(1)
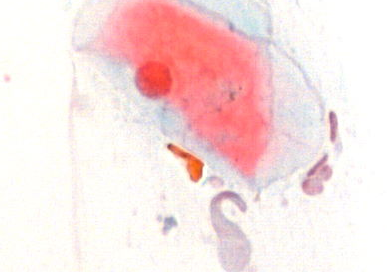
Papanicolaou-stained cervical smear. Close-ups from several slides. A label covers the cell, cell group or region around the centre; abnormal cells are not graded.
Screening result: negative for intraepithelial lesion or malignancy (NILM)
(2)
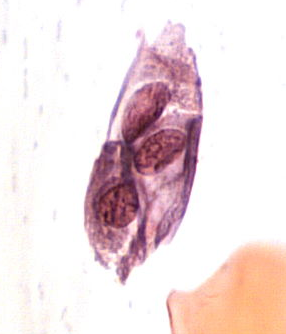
Screening result: abnormal epithelial cells
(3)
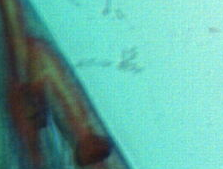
Screening result: unsuitable for assessment
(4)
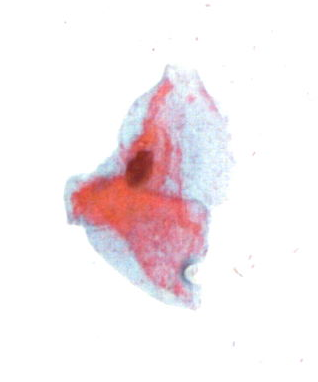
Screening result: negative for intraepithelial lesion or malignancy (NILM)
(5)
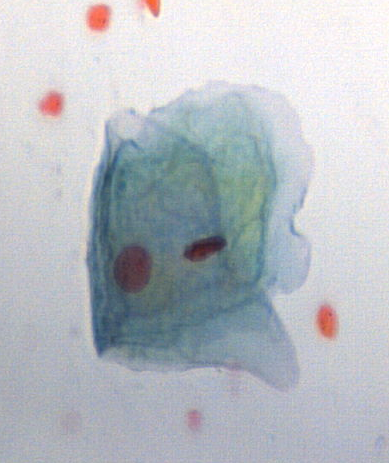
Screening result: negative for intraepithelial lesion or malignancy (NILM)